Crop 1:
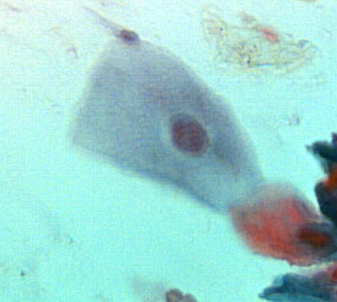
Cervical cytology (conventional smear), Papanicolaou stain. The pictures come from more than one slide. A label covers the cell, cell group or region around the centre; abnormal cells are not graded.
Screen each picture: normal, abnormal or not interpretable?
Classified as negative for intraepithelial lesion or malignancy (NILM).
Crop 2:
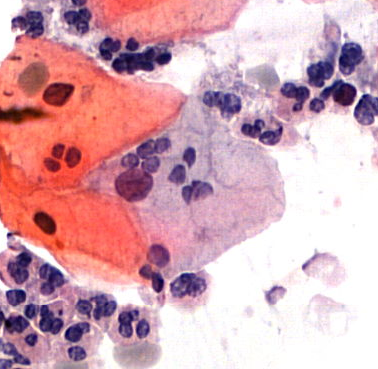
Classified as negative for intraepithelial lesion or malignancy (NILM).
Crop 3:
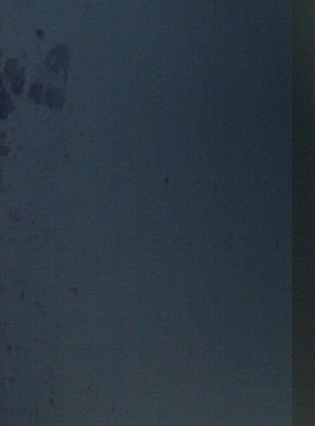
Classified as not interpretable.
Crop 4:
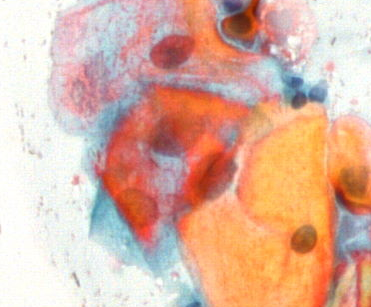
Seen here: abnormal epithelial cells.
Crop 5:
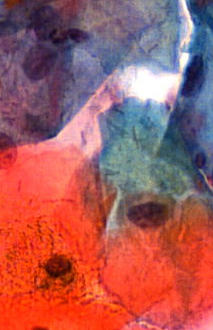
Read as negative for intraepithelial lesion or malignancy (NILM).